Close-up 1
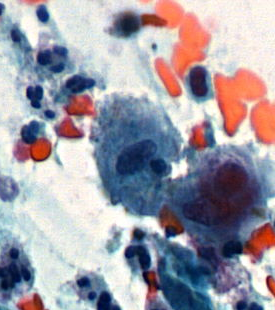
Digitized Pap smear, conventional preparation.
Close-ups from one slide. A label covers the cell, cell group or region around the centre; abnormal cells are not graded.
Interpretation: abnormal epithelial cells.
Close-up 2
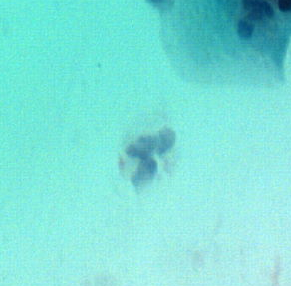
Classified as unsuitable for assessment.
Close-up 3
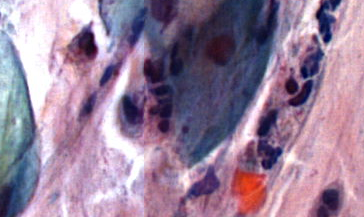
Interpretation: normal cells (NILM).
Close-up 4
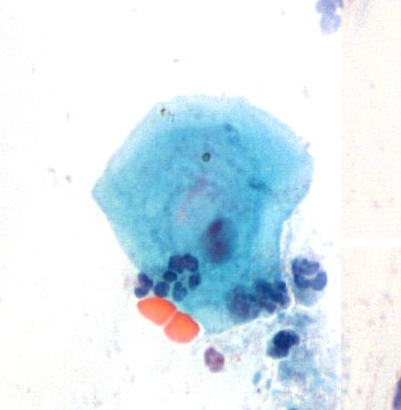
Read as normal cells (NILM).
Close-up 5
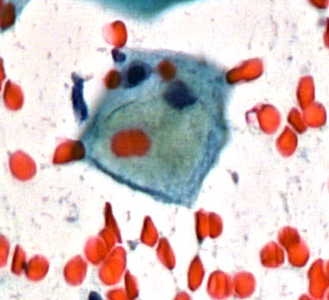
Seen here: normal cells (NILM).
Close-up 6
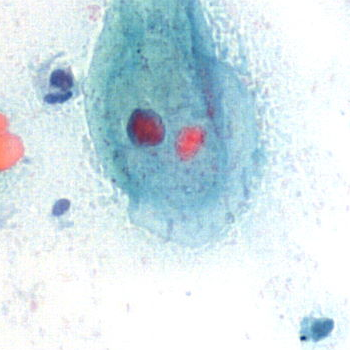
Normal cells (NILM).